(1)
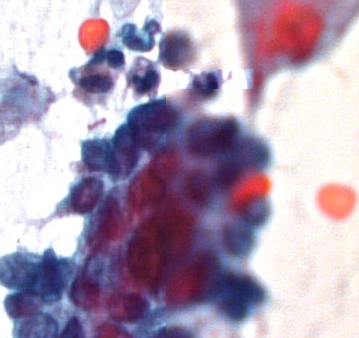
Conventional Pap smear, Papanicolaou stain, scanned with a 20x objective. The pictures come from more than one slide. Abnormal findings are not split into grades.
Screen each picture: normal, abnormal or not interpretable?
Classified as abnormal epithelial cells.
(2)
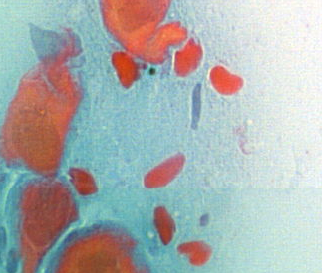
Seen here: not interpretable.
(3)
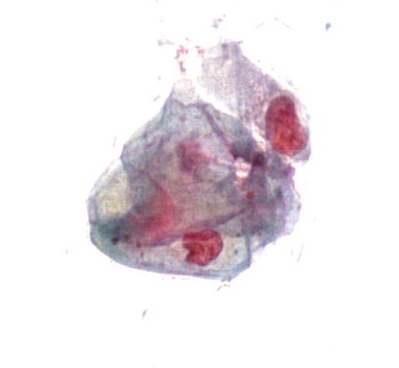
Classified as abnormal epithelial cells.
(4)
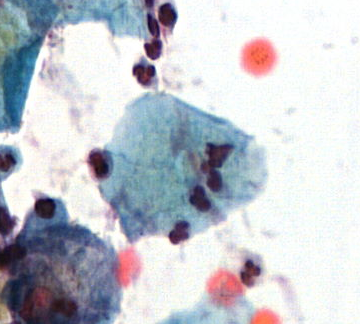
Classified as not interpretable.
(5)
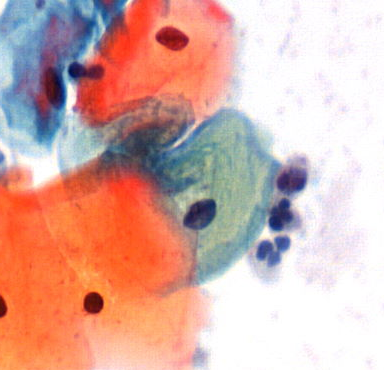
Read as negative for intraepithelial lesion or malignancy (NILM).